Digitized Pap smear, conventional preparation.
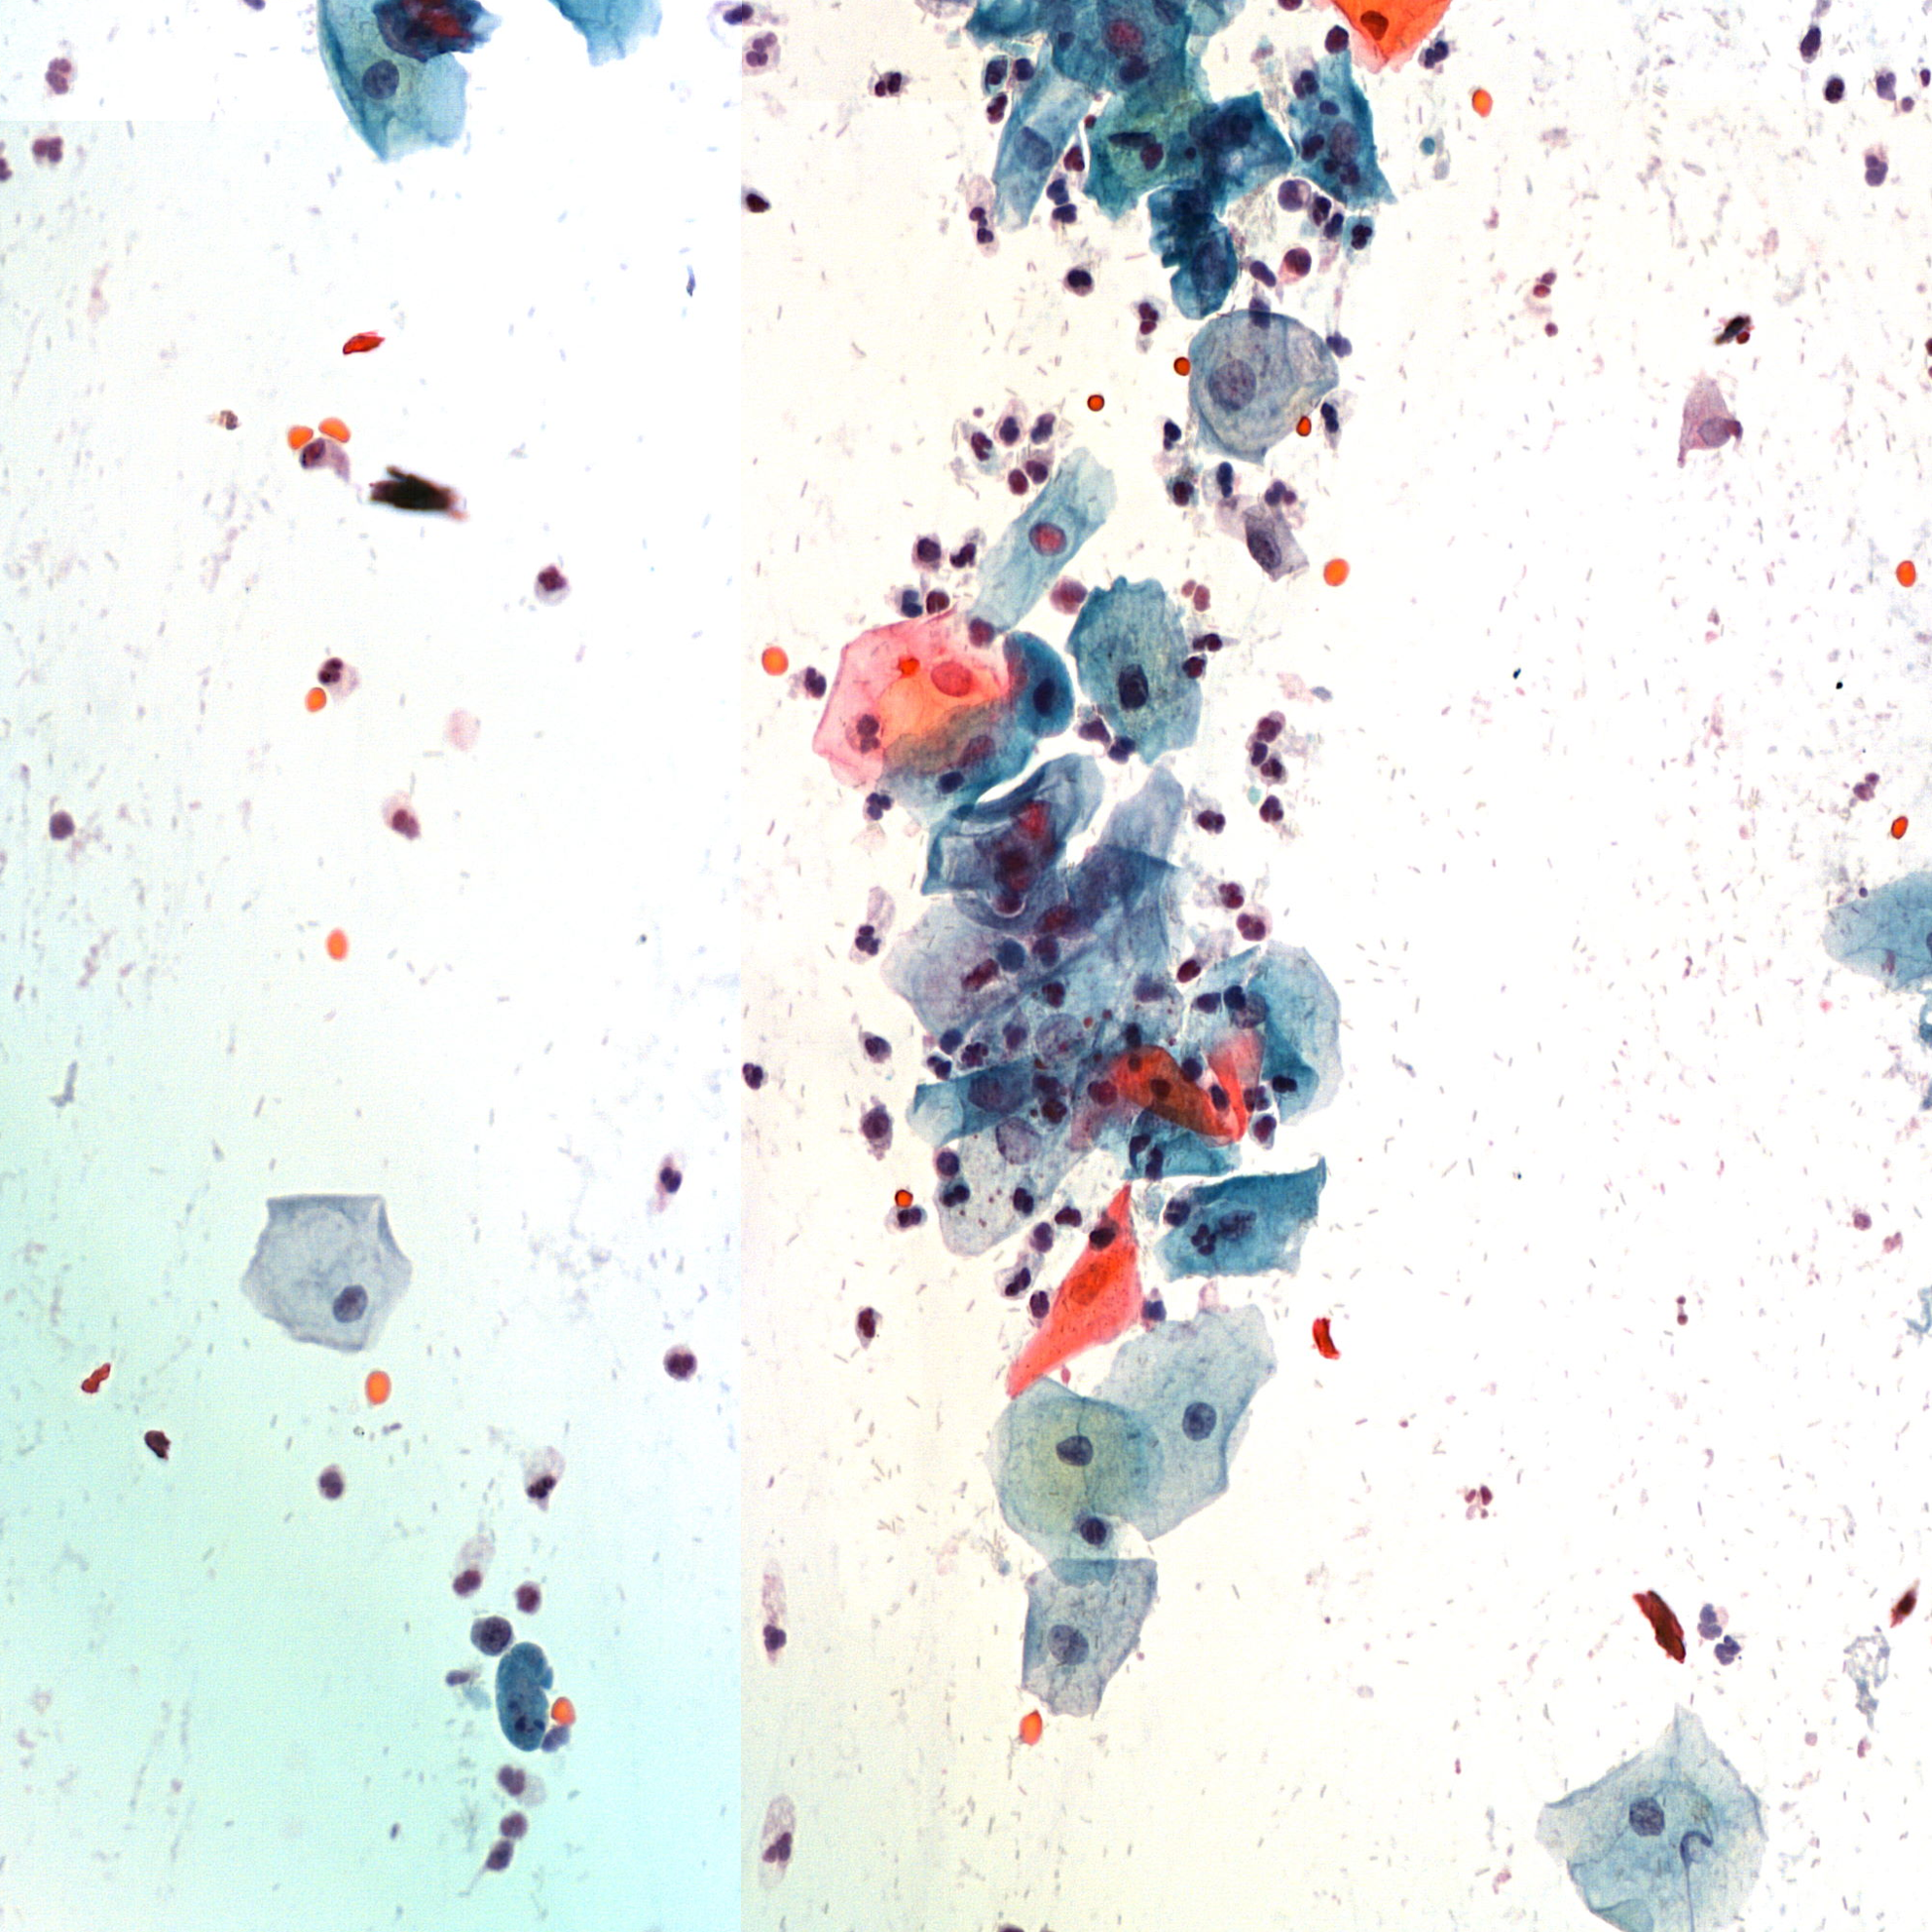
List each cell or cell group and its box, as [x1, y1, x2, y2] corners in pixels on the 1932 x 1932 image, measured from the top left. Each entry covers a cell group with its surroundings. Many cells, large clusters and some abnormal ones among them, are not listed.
- [1098, 219, 1428, 548]: abnormal epithelial cells
- [984, 491, 1297, 843]: abnormal epithelial cells
- [1071, 1076, 1416, 1368]: abnormal epithelial cells